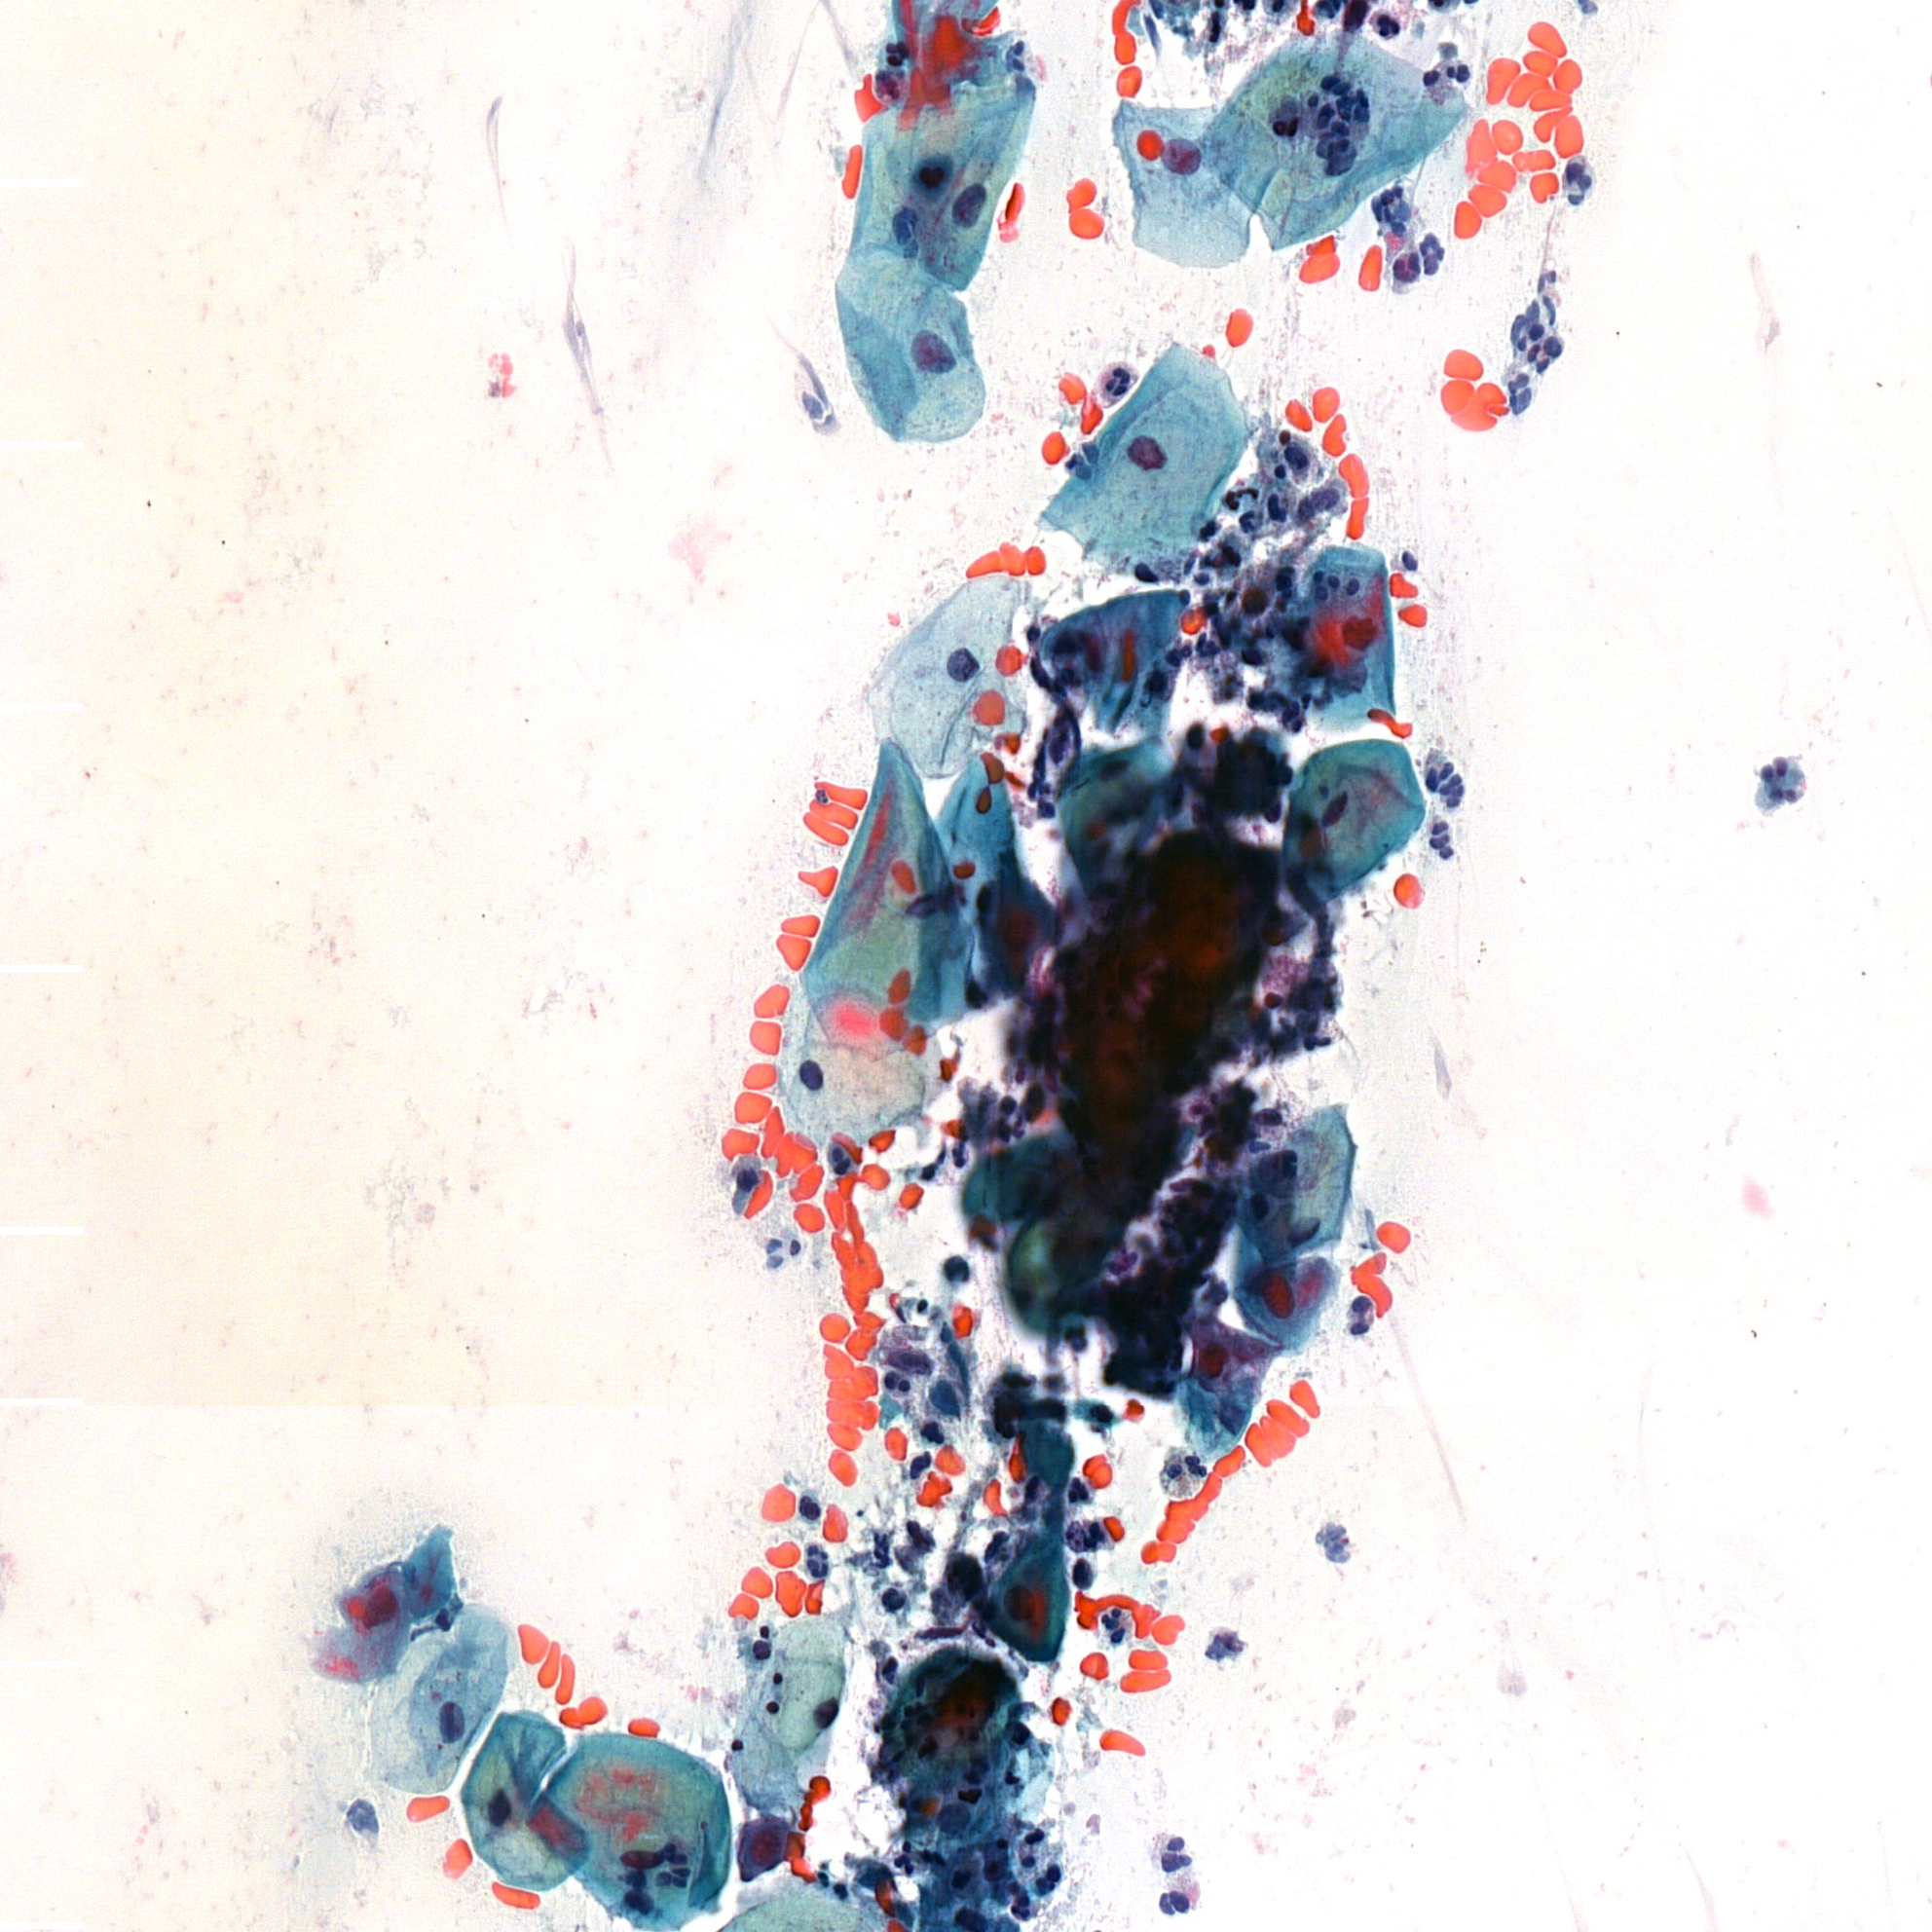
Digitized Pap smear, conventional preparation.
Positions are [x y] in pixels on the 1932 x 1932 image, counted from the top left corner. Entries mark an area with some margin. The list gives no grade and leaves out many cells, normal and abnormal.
1. Normal, NILM: [1298 176]
2. Normal, NILM: [1150 465]
3. Normal, NILM: [1326 632]
4. Normal, NILM: [793 1717]